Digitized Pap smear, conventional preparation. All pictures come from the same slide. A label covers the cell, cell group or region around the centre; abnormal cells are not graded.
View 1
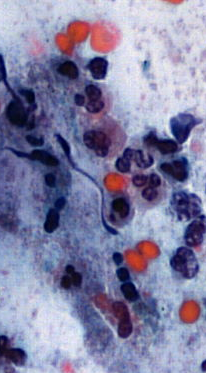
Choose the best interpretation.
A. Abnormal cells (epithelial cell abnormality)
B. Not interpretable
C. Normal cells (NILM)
B. Not interpretable
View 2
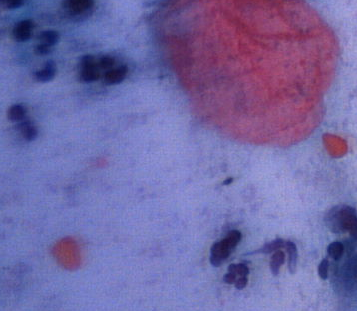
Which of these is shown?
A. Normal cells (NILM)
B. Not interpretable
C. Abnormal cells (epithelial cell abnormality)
B. Not interpretable
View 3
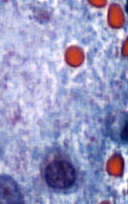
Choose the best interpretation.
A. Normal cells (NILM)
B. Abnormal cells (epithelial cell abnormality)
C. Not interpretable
C. Not interpretable